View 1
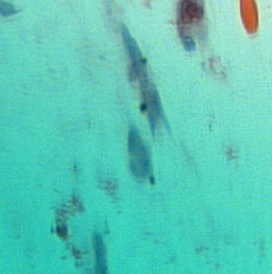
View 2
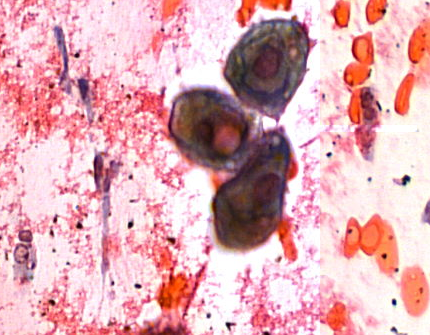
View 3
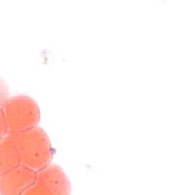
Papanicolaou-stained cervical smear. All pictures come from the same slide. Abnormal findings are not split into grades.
View 1: not interpretable
View 2: no epithelial abnormality (NILM)
View 3: not interpretable